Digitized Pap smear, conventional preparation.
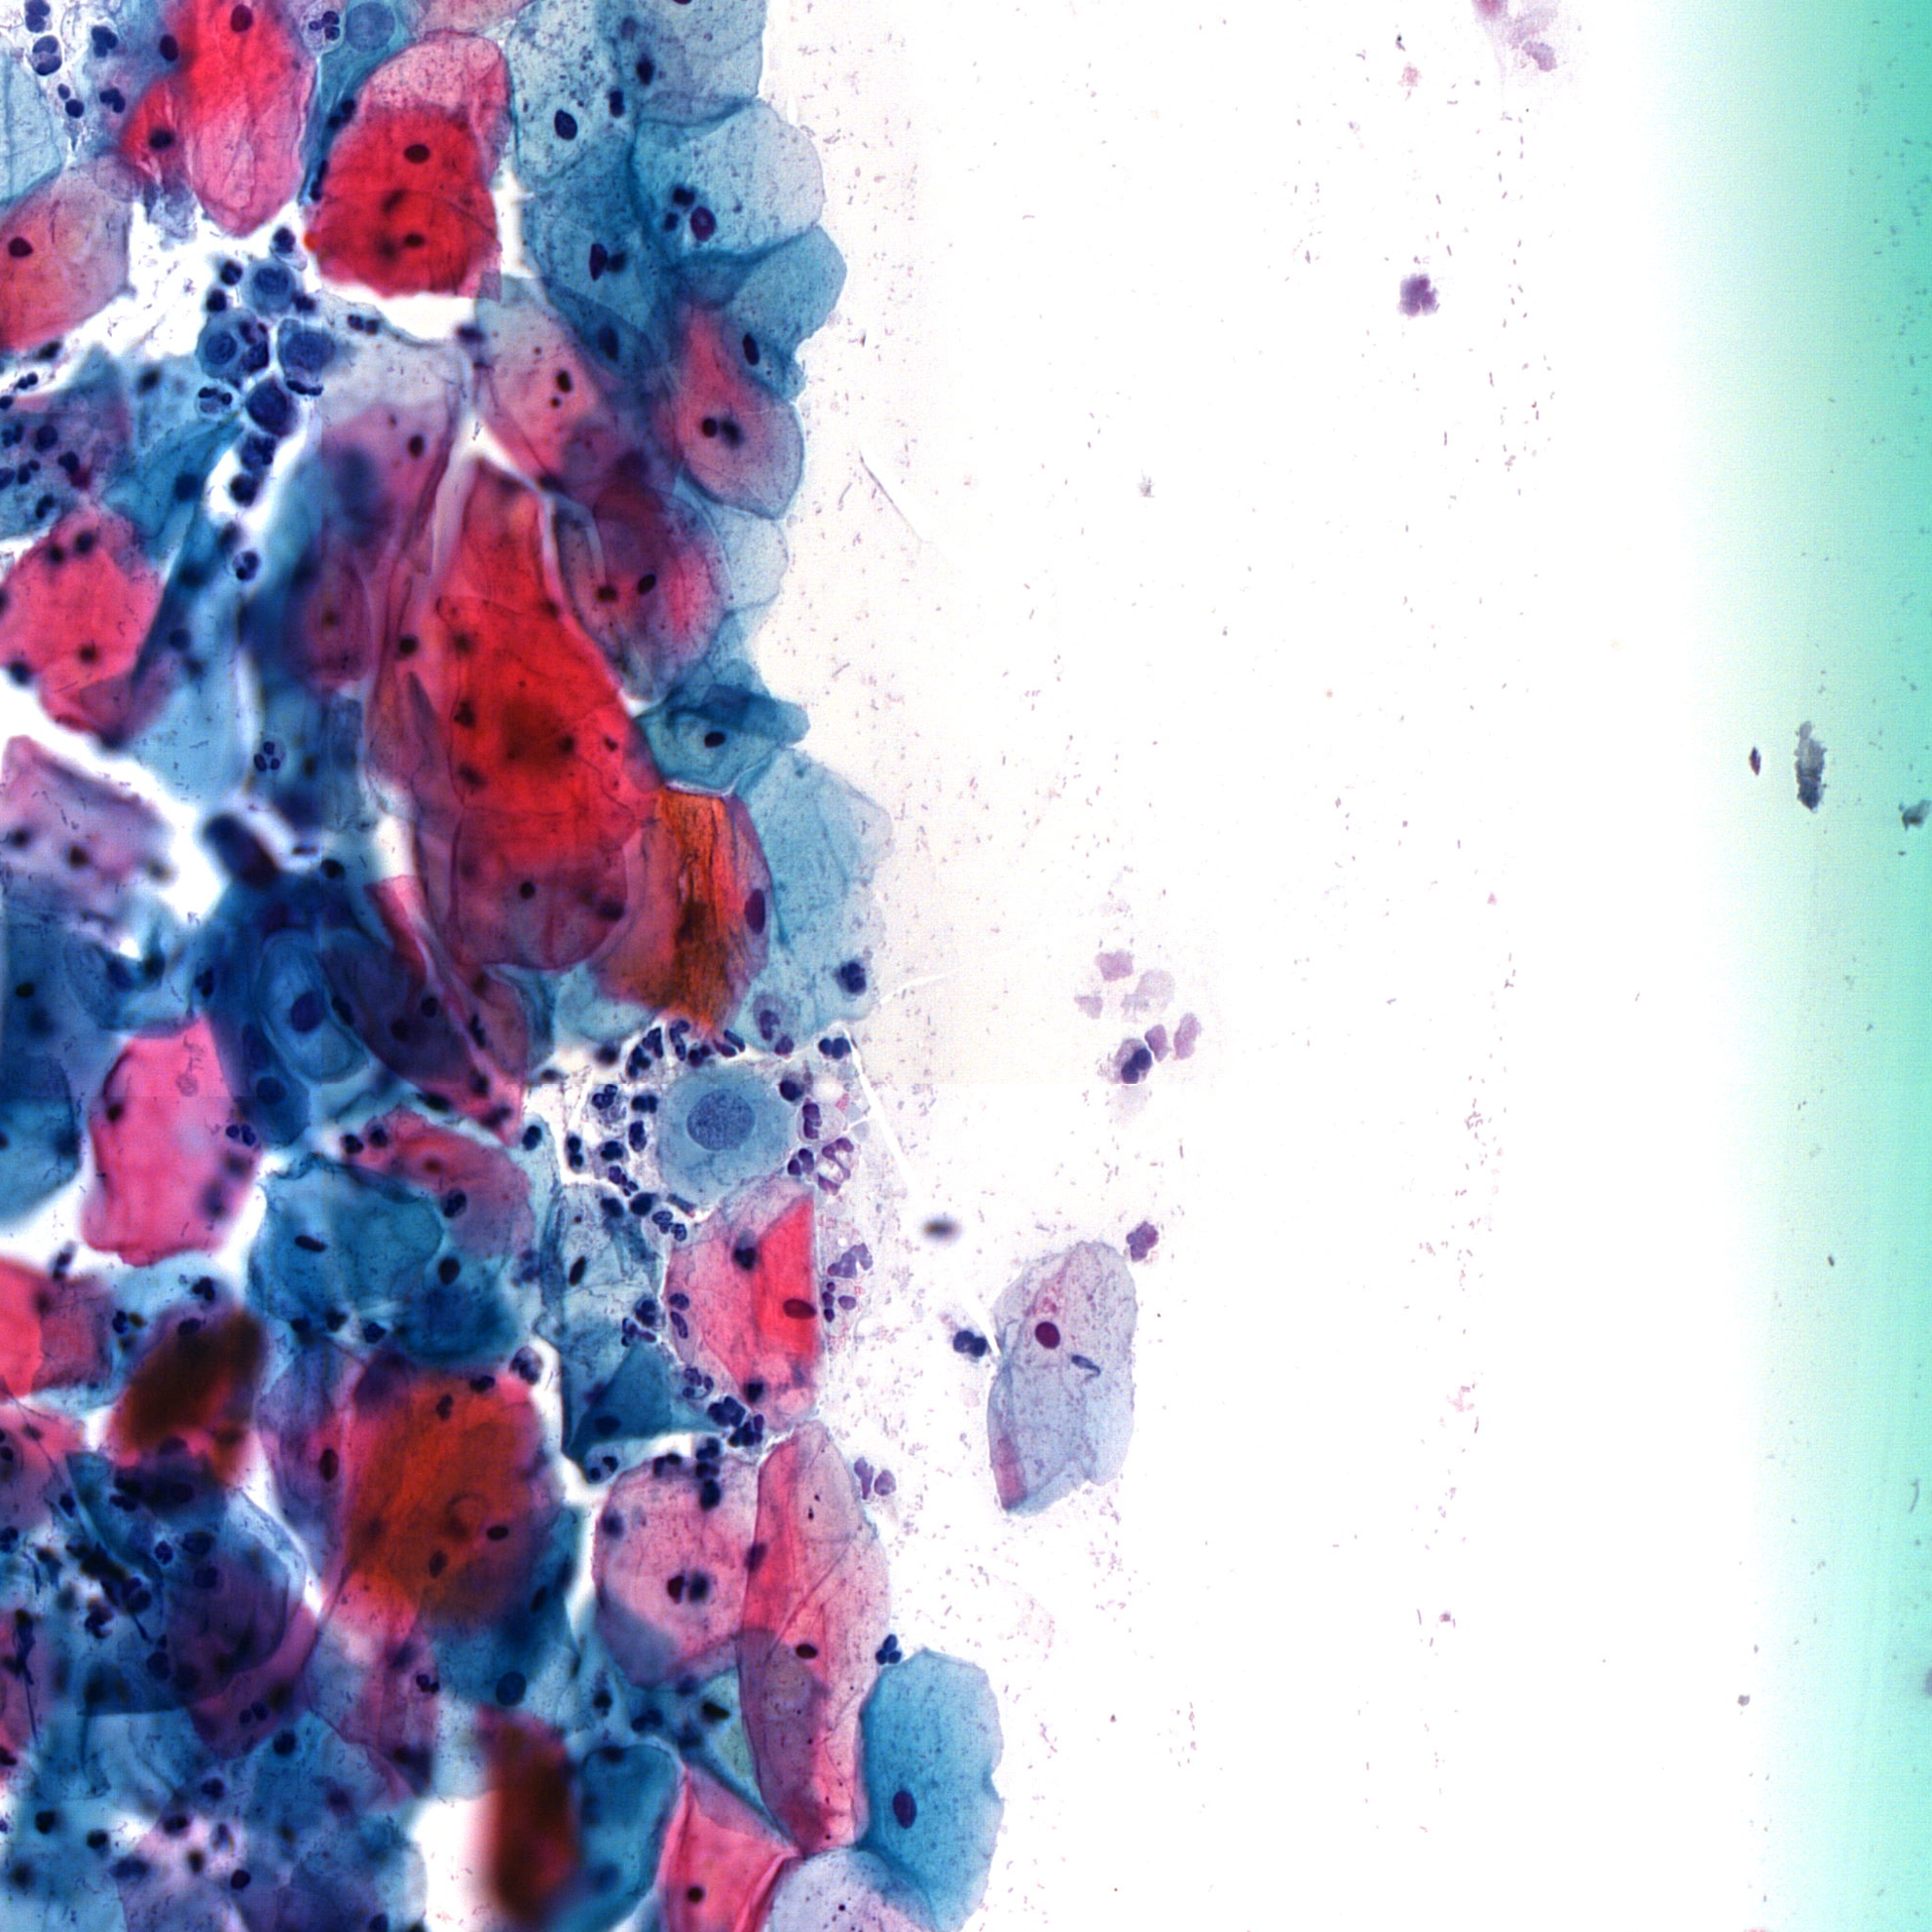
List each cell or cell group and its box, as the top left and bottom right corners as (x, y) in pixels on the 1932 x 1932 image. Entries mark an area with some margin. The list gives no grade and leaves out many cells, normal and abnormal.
1. Abnormal cells (epithelial cell abnormality): (295, 0), (520, 126)
2. Abnormal cells (epithelial cell abnormality): (563, 979), (875, 1291)